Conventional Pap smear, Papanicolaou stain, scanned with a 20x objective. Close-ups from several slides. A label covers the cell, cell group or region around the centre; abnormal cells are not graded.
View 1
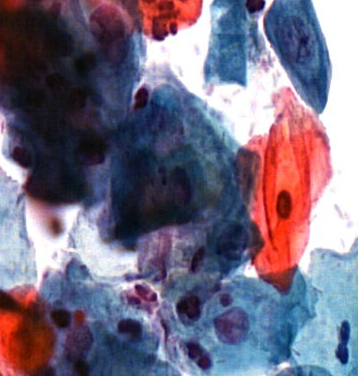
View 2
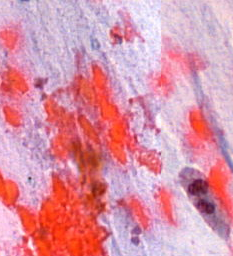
{"view_1": "normal cells (NILM)", "view_2": "not interpretable"}